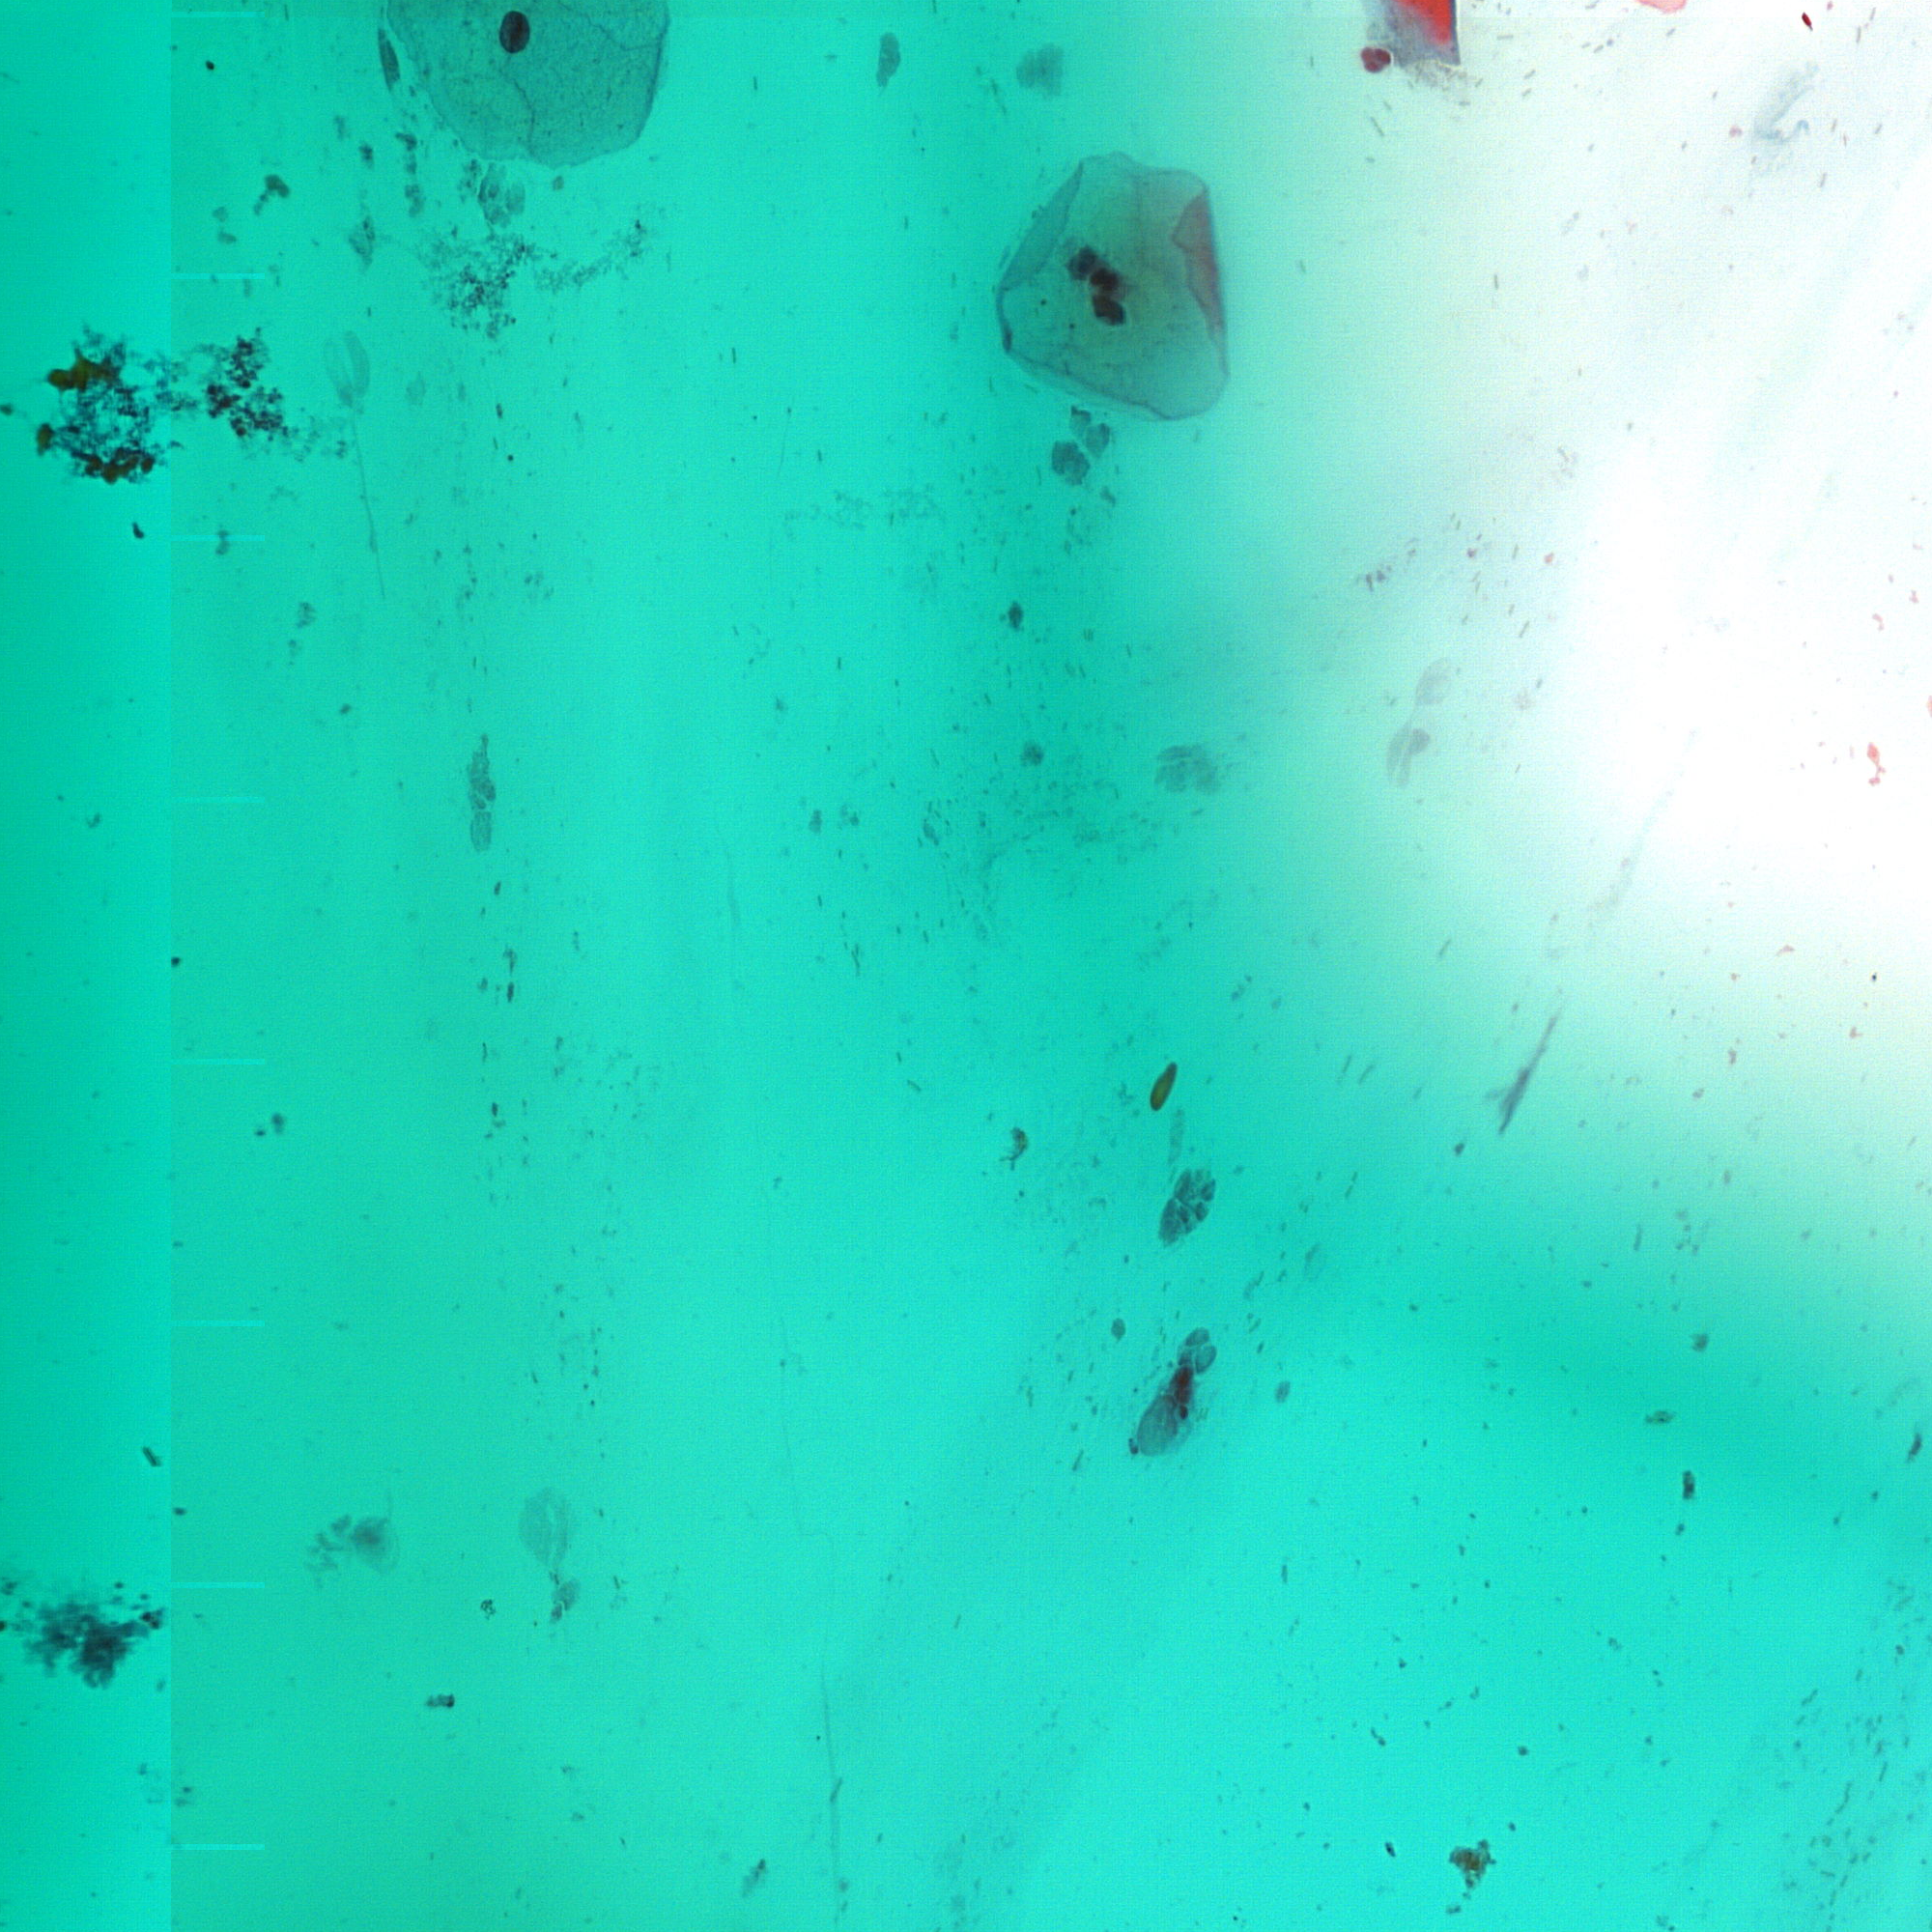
Cervical cytology (conventional smear), Papanicolaou stain.
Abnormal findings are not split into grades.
Screening result: not suitable for evaluation